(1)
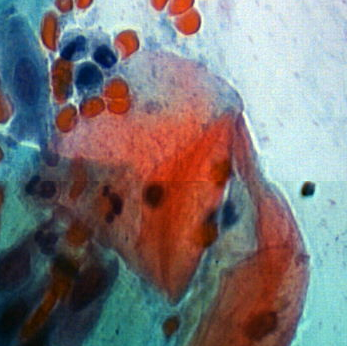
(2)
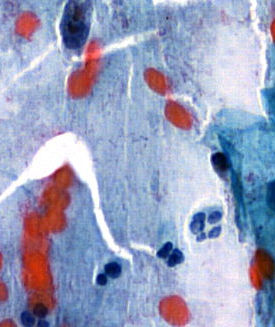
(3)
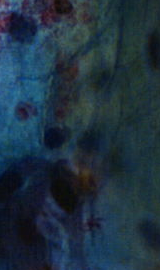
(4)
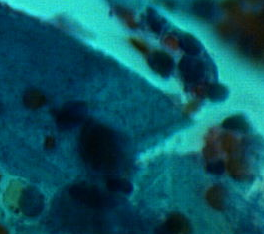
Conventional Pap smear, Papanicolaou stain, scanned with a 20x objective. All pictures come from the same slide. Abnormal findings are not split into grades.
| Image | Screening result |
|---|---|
| 1 | negative for intraepithelial lesion or malignancy (NILM) |
| 2 | unsuitable for assessment |
| 3 | unsuitable for assessment |
| 4 | unsuitable for assessment |